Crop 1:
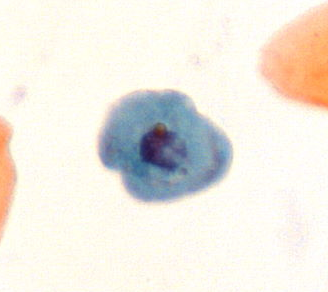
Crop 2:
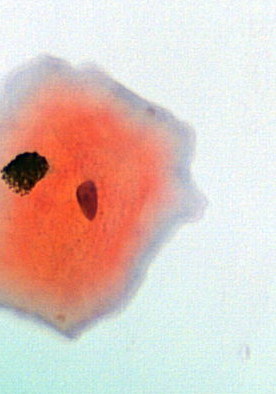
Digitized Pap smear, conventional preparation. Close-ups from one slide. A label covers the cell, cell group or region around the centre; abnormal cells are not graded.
Crop 1: epithelial cell abnormality
Crop 2: normal cells (NILM)